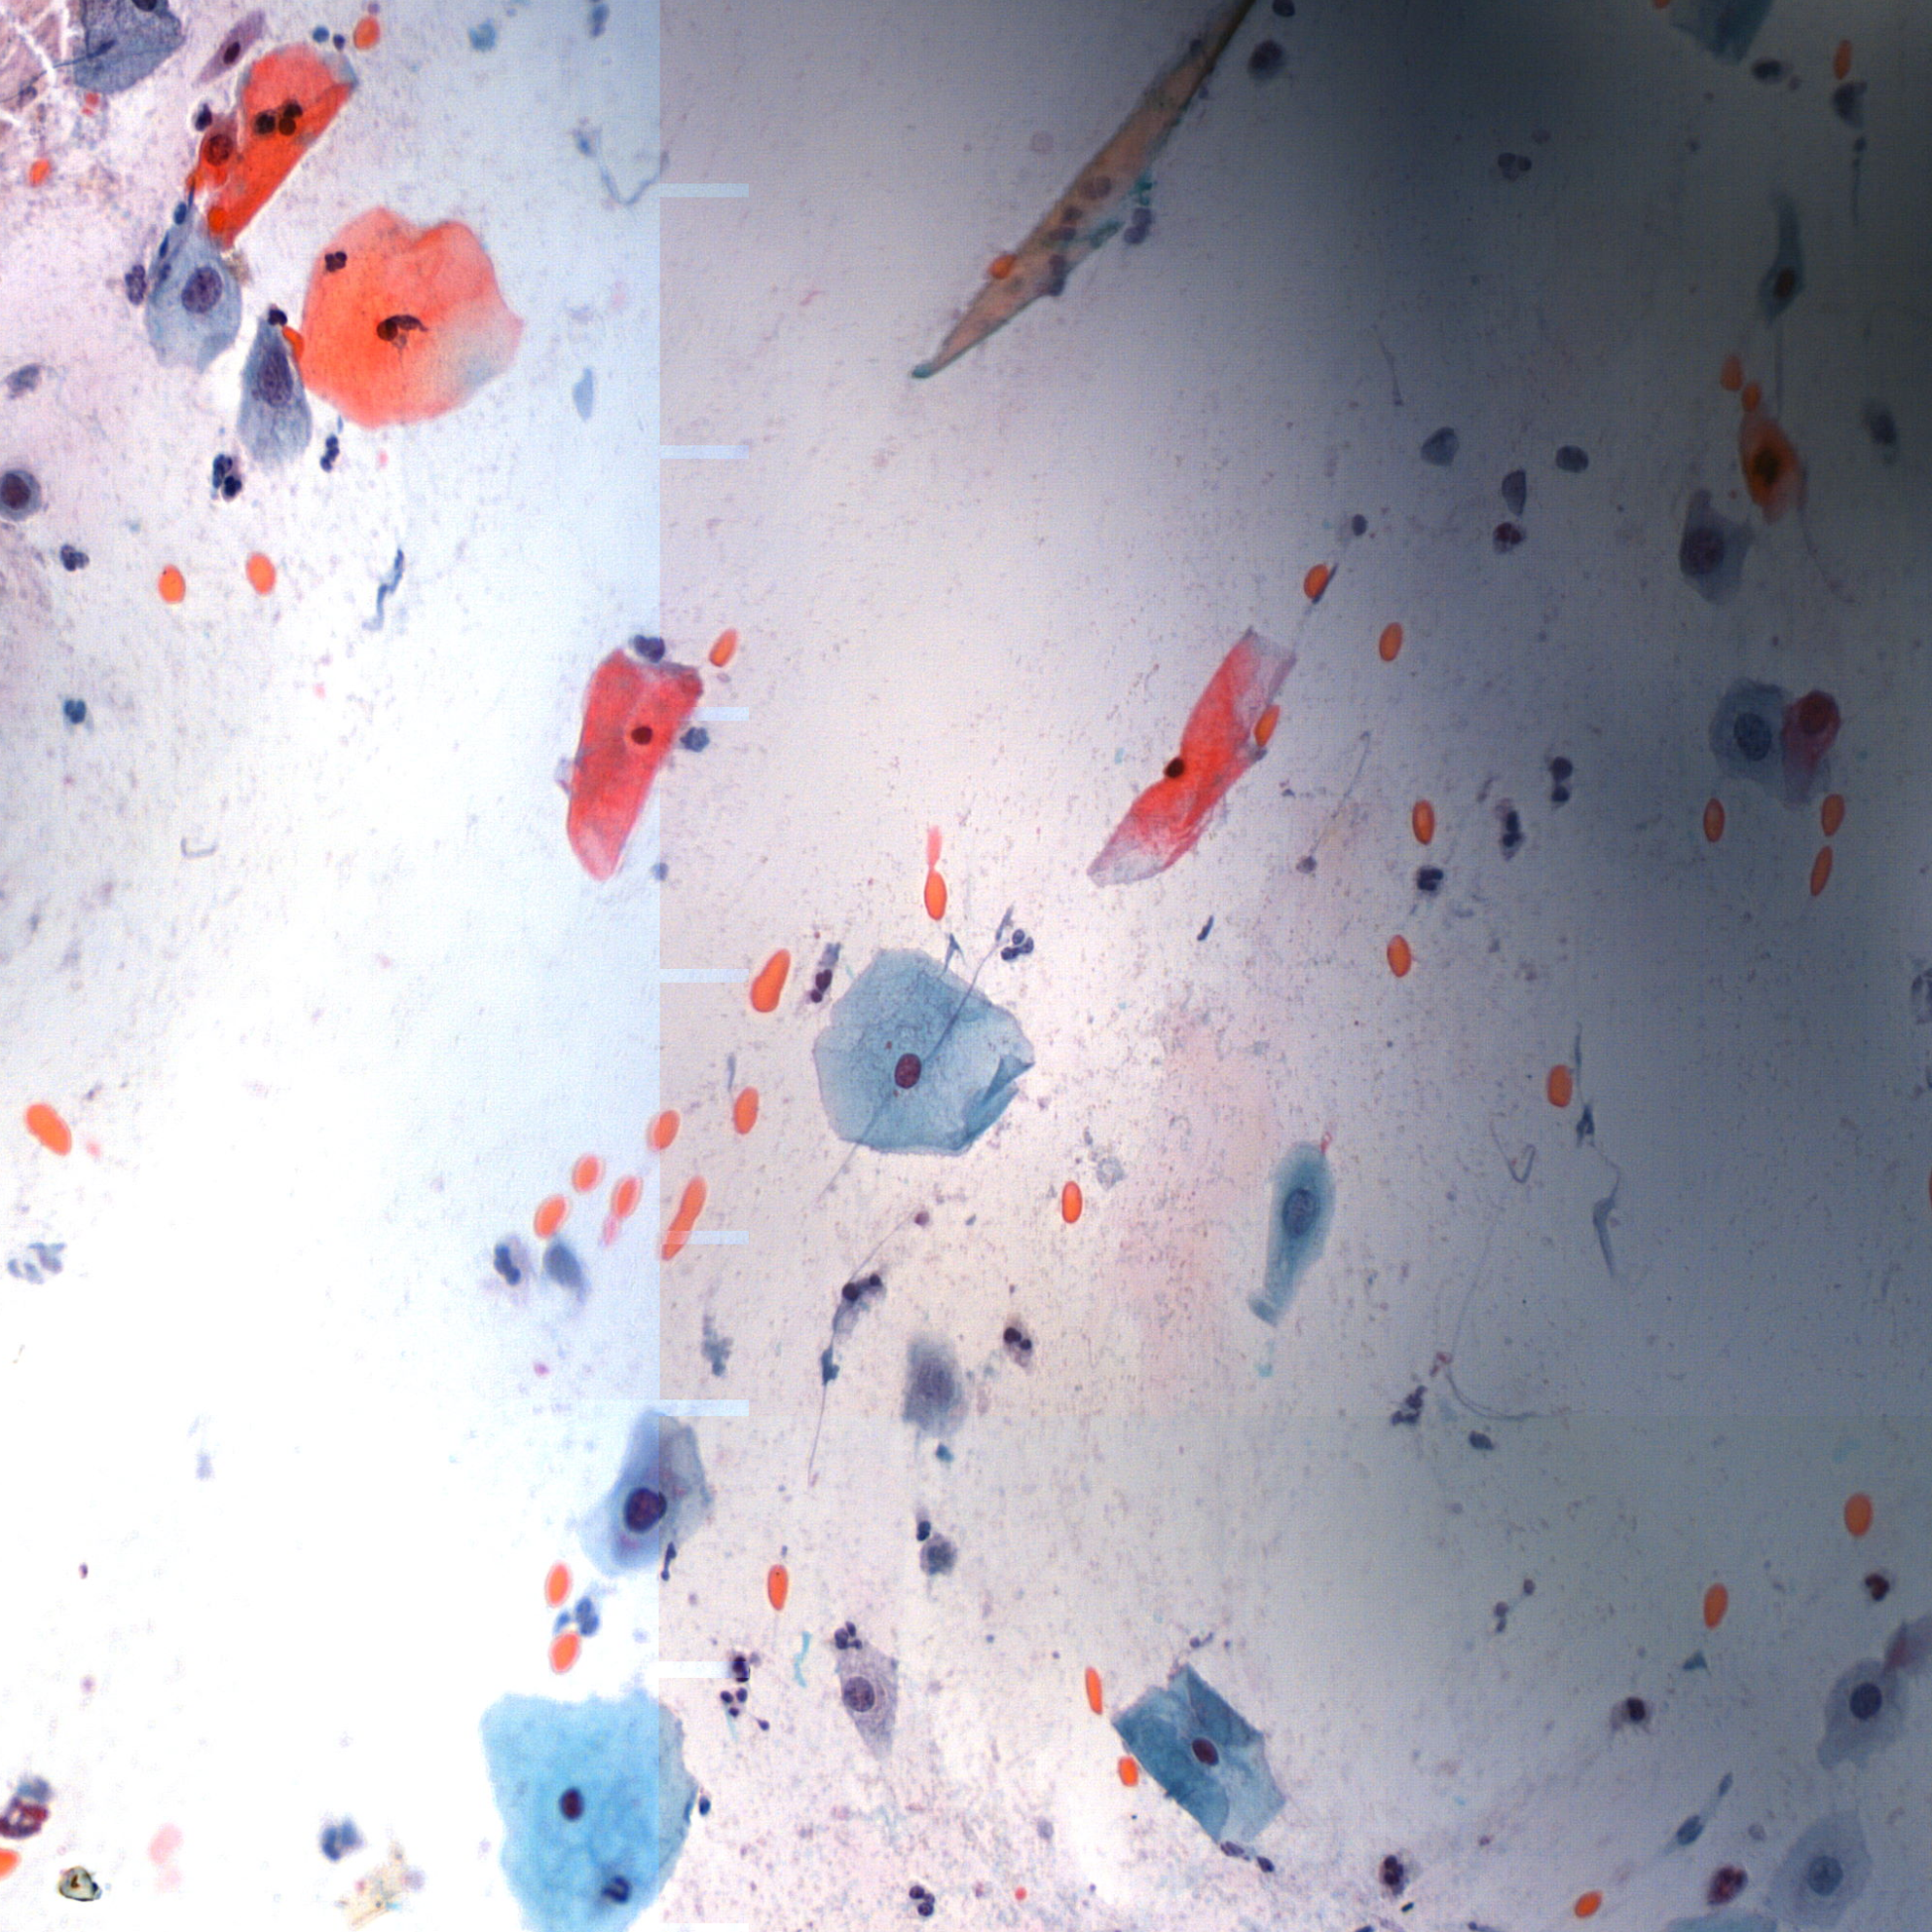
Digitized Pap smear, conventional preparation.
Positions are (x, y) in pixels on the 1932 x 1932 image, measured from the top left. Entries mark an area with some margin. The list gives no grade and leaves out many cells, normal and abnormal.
- (923, 1052): normal, NILM
- (1202, 1759): normal, NILM
- (587, 1766): normal, NILM